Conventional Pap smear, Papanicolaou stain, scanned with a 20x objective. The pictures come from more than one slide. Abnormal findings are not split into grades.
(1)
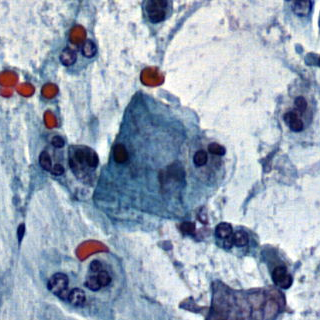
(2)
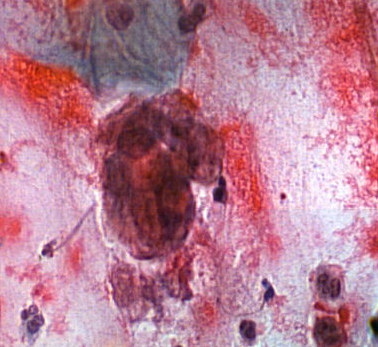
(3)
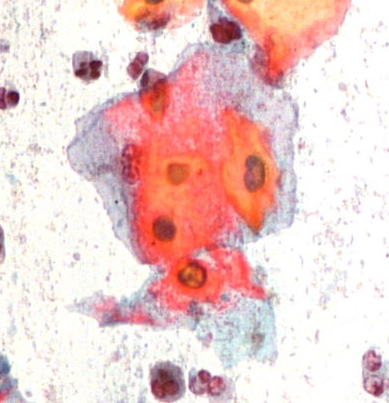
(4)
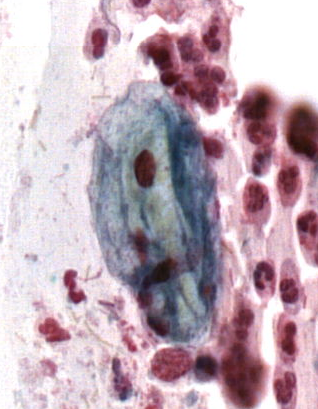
{"image_1": "not interpretable", "image_2": "not interpretable", "image_3": "normal cells (NILM)", "image_4": "normal cells (NILM)"}